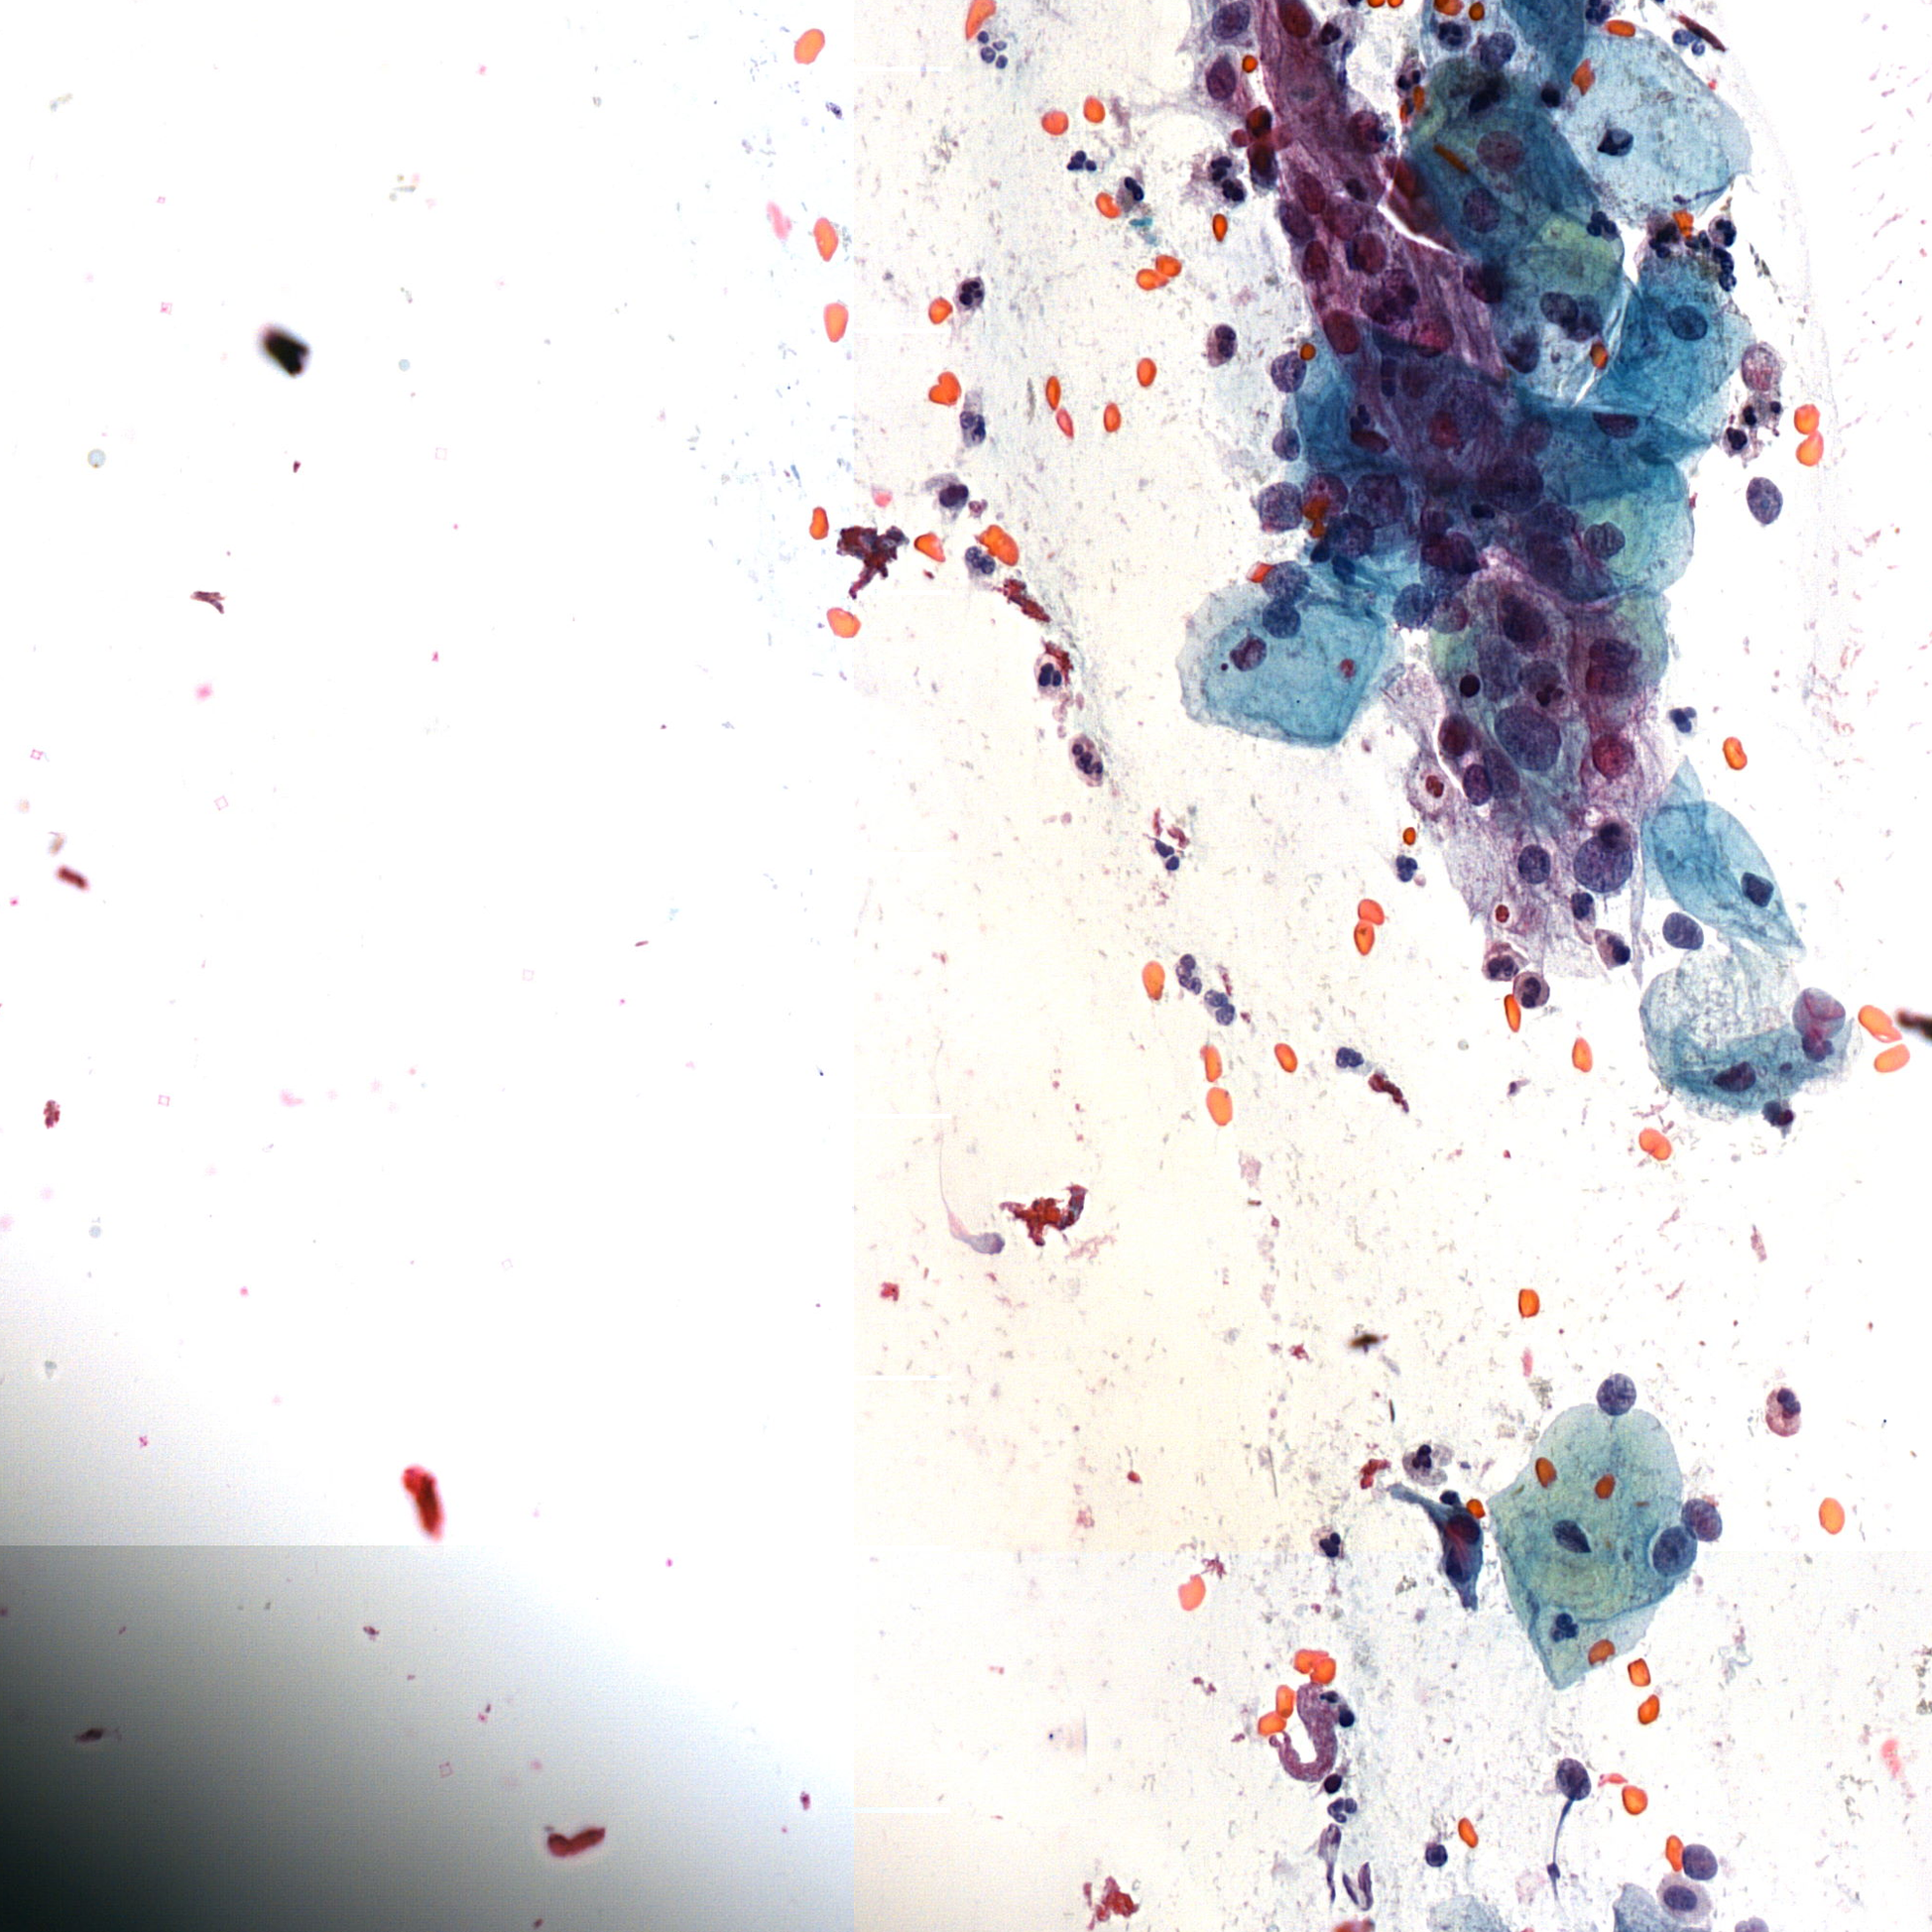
Digitized Pap smear, conventional preparation.
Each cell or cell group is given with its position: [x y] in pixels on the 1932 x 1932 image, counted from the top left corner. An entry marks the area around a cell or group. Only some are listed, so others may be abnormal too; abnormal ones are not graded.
Abnormal cells (epithelial cell abnormality): [1236 19]
Negative for intraepithelial lesion or malignancy (NILM): [1595 1524]